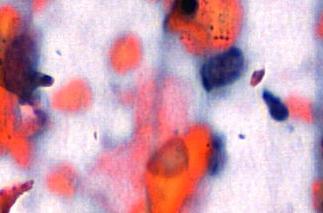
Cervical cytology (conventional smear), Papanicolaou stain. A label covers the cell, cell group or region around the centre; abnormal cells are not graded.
{"screening_result": "abnormal cells (epithelial cell abnormality)"}